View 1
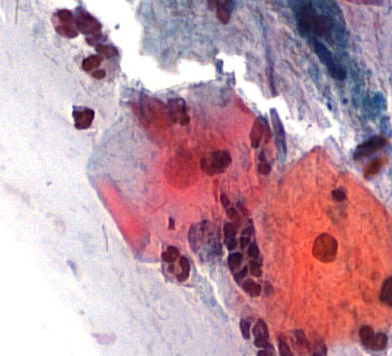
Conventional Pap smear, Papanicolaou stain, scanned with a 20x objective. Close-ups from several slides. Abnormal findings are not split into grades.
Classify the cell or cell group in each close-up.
Normal, NILM.
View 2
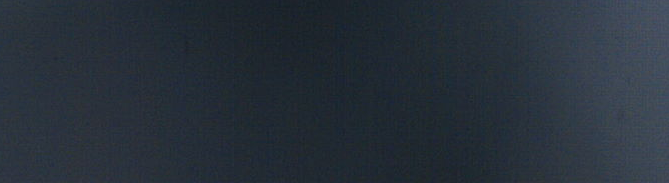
Interpretation: unsuitable for assessment.
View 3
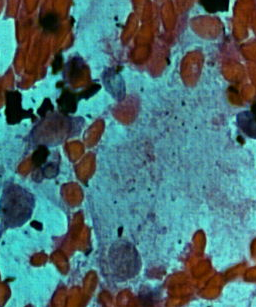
Classified as unsuitable for assessment.
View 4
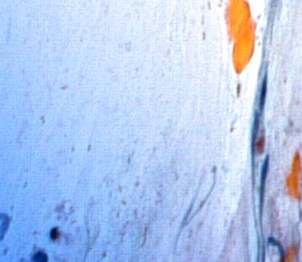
Interpretation: unsuitable for assessment.